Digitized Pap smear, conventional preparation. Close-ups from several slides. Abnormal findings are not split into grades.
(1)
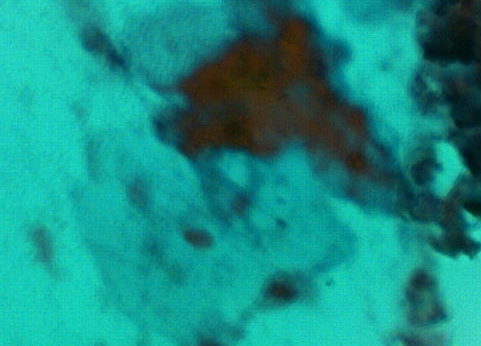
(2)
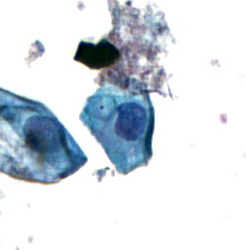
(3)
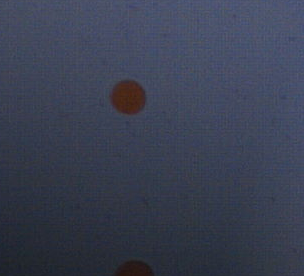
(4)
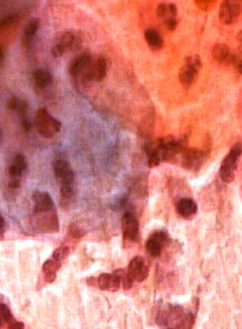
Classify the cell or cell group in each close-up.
Image 1: unsuitable for assessment
Image 2: abnormal cells (epithelial cell abnormality)
Image 3: unsuitable for assessment
Image 4: unsuitable for assessment